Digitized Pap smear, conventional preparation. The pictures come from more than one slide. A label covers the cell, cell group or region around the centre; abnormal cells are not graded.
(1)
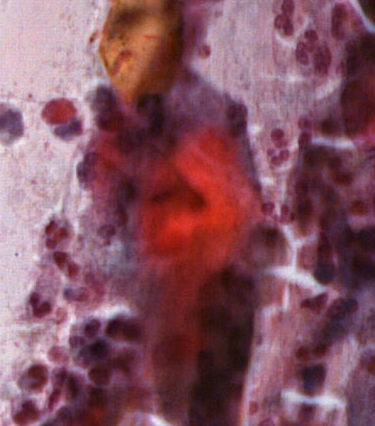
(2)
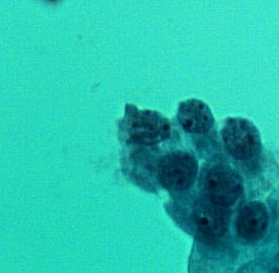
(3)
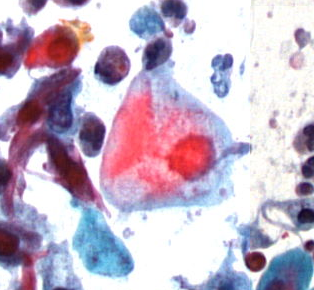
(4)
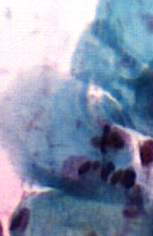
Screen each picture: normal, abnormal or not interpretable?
Image 1: unsuitable for assessment
Image 2: no epithelial abnormality (NILM)
Image 3: abnormal cells (epithelial cell abnormality)
Image 4: no epithelial abnormality (NILM)